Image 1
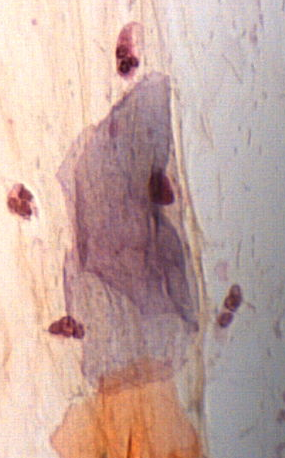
Digitized Pap smear, conventional preparation.
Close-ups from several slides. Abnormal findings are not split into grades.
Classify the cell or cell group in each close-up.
Read as normal, NILM.
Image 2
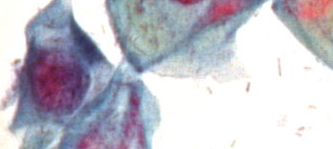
Classified as epithelial cell abnormality.
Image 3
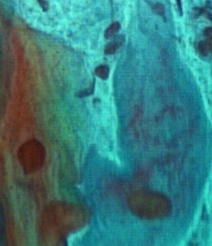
Interpretation: normal, NILM.
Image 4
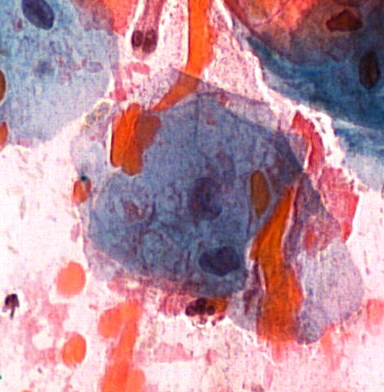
Read as normal, NILM.
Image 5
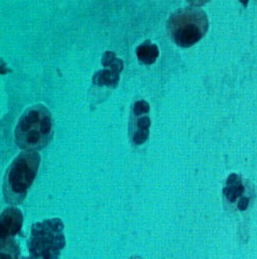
Read as unsuitable for assessment.